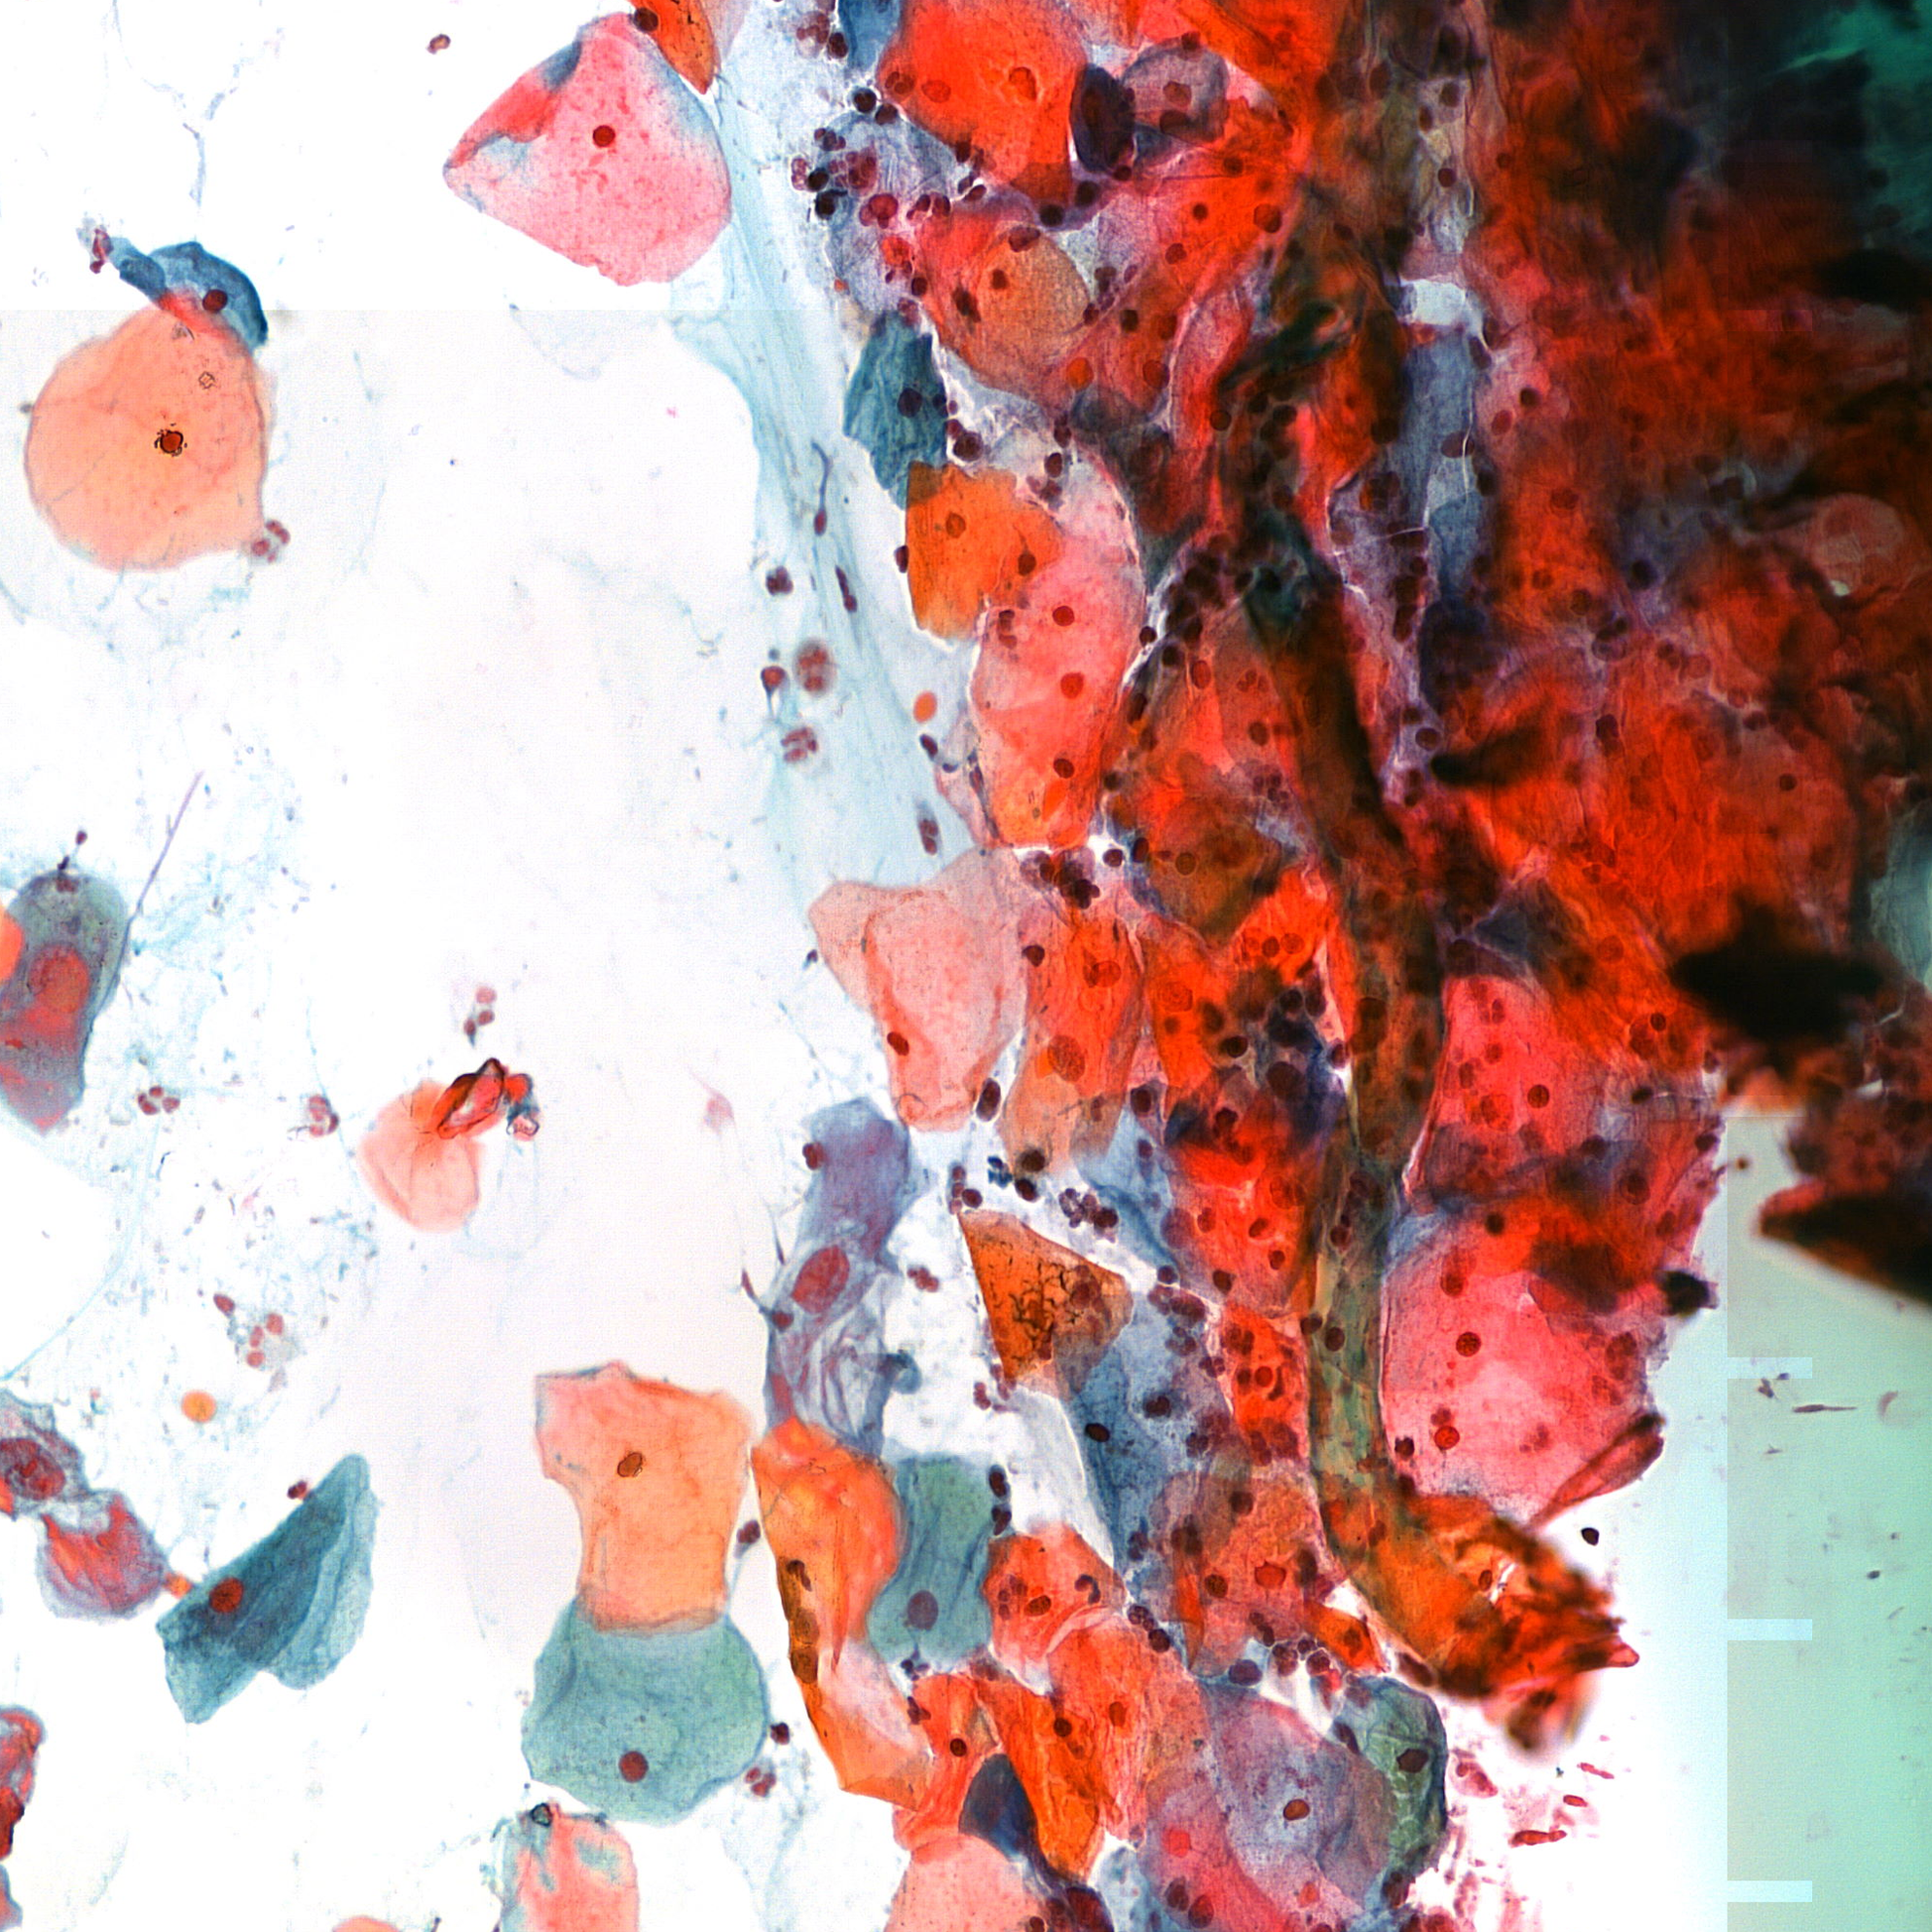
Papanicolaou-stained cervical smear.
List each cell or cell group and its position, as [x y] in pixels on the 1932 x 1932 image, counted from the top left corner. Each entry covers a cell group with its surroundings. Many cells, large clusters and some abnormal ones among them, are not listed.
Epithelial cell abnormality: [62 999]; [1383 1332]
Normal, NILM: [605 184]; [194 307]; [1006 366]; [897 405]; [1153 1438]; [936 1557]; [96 1560]; [274 1588]; [650 1703]